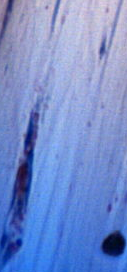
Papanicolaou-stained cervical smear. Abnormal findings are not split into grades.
Interpretation: not suitable for evaluation.